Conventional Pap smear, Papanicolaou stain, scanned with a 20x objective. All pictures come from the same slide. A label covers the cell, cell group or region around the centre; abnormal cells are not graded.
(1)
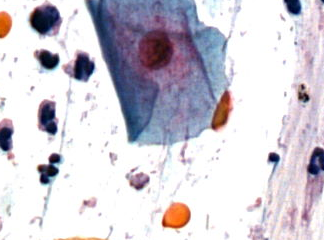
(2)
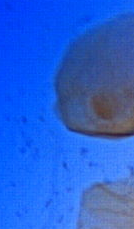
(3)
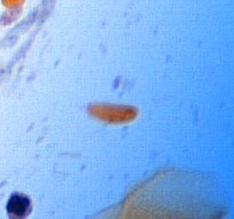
Image 1: normal cells (NILM)
Image 2: not suitable for evaluation
Image 3: not suitable for evaluation